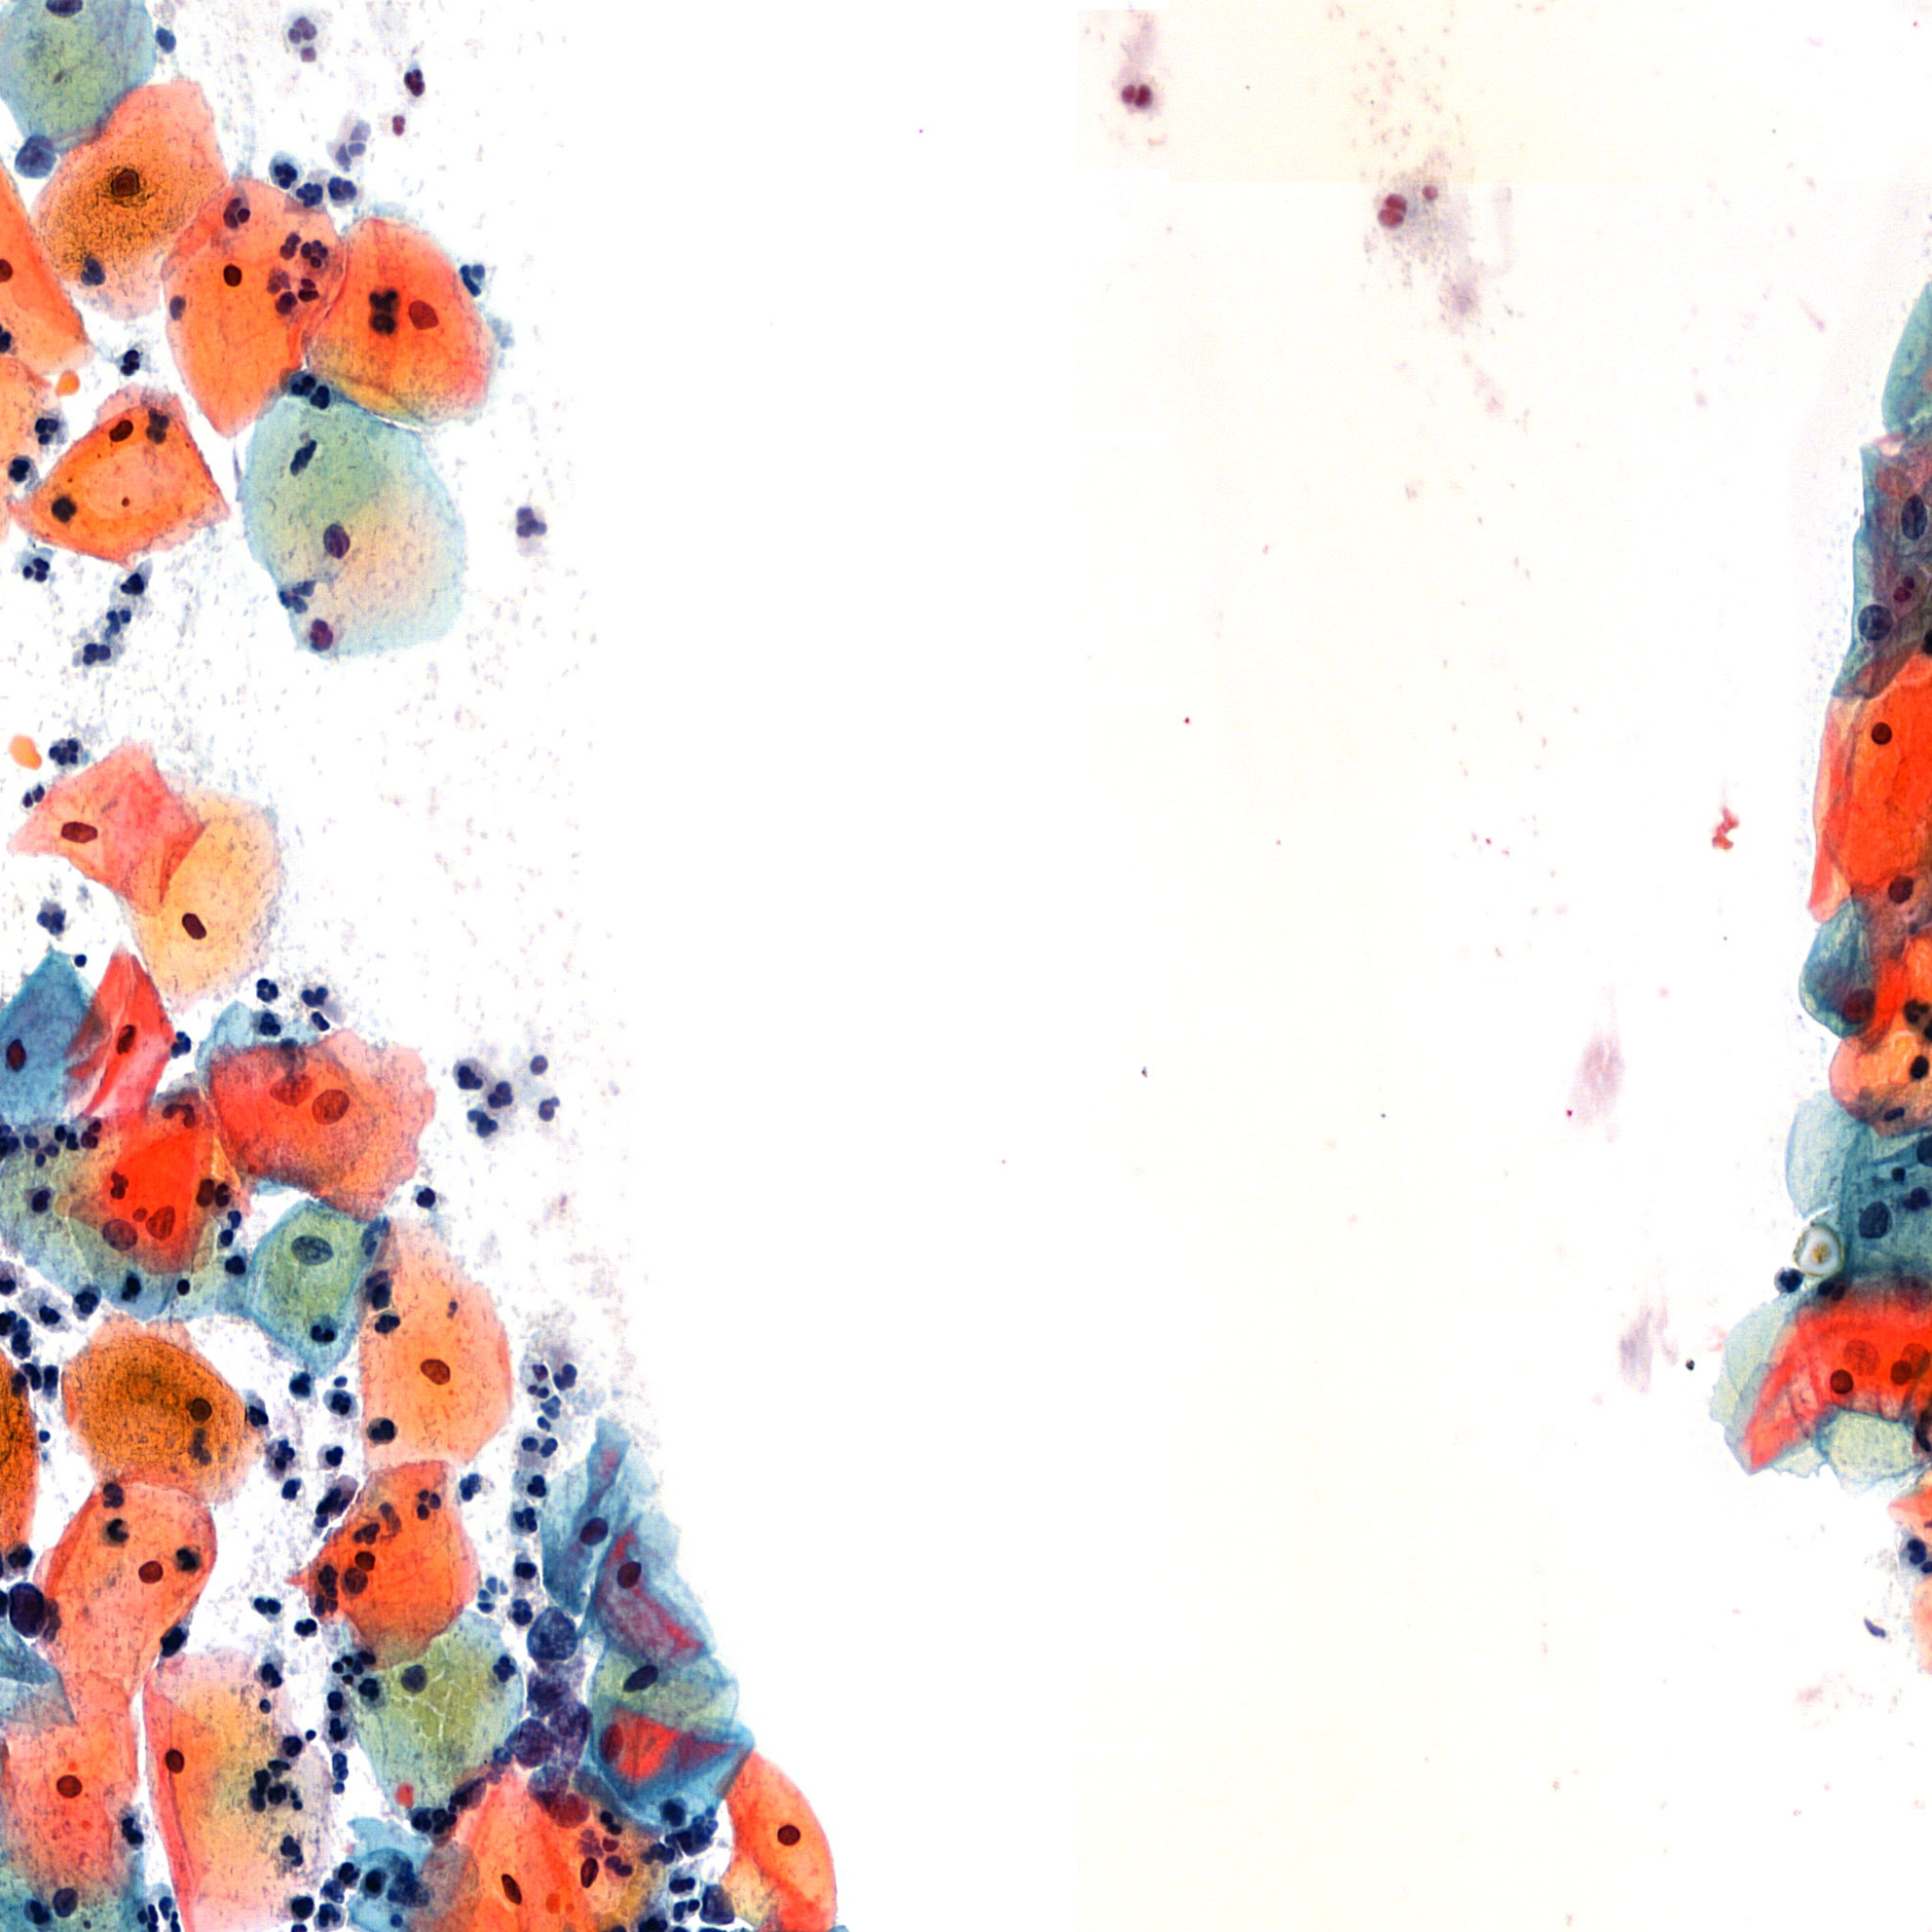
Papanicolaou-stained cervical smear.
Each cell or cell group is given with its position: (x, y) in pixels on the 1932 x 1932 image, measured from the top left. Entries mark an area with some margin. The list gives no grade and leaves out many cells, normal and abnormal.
- (85, 71): normal cells (NILM)
- (328, 475): normal cells (NILM)
- (1897, 490): normal cells (NILM)
- (1874, 947): normal cells (NILM)
- (308, 1065): abnormal cells (epithelial cell abnormality)
- (316, 1280): normal cells (NILM)